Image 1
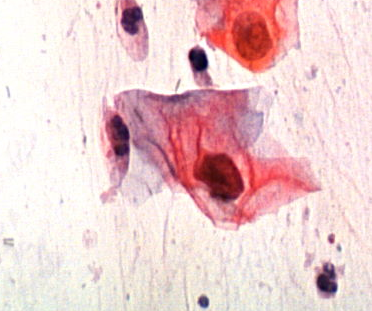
Conventional Pap smear, Papanicolaou stain, scanned with a 20x objective.
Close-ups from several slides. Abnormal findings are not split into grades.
Read as epithelial cell abnormality.
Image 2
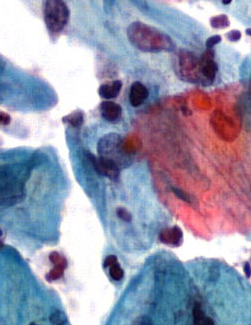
Interpretation: epithelial cell abnormality.